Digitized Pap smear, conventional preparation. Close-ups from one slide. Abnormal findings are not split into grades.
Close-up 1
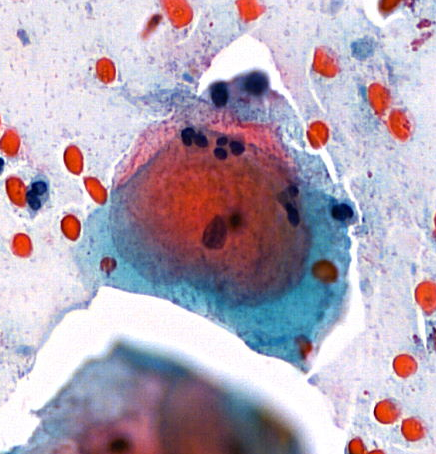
Screening result: normal, NILM
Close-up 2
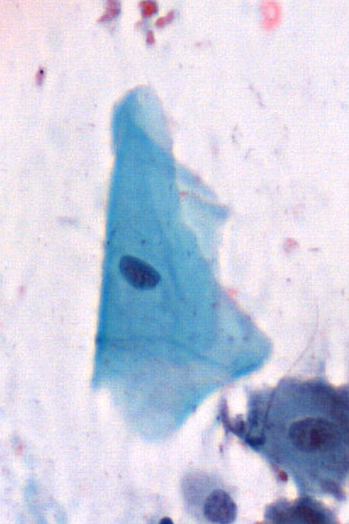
Screening result: normal, NILM
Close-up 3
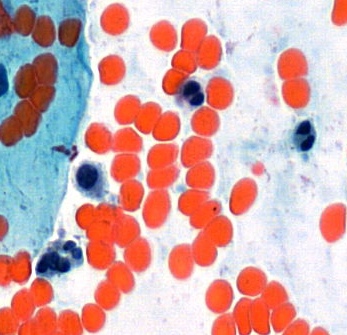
Screening result: not suitable for evaluation
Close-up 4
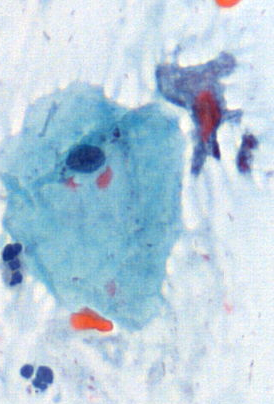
Screening result: normal, NILM
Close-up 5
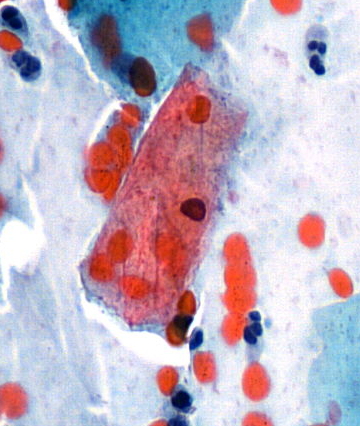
Screening result: normal, NILM